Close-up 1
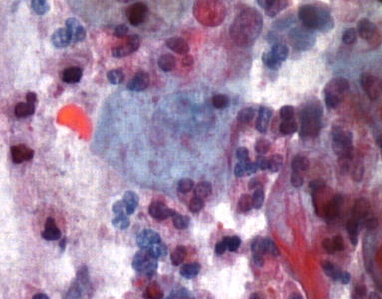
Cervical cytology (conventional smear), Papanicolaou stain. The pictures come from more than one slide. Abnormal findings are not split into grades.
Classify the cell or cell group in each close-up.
Read as unsuitable for assessment.
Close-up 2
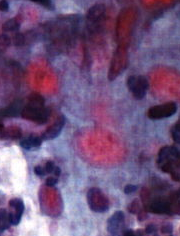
Seen here: abnormal epithelial cells.
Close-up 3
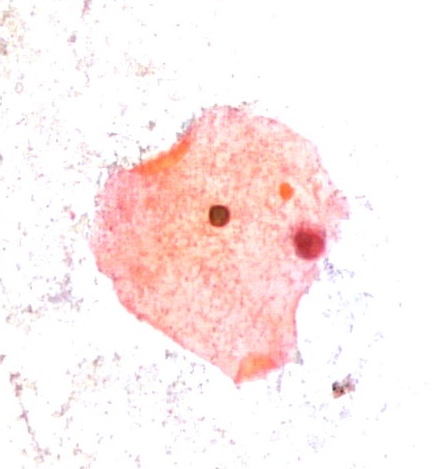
Classified as no epithelial abnormality (NILM).
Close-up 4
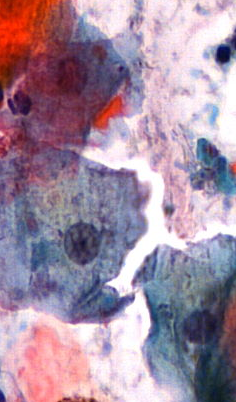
Read as no epithelial abnormality (NILM).